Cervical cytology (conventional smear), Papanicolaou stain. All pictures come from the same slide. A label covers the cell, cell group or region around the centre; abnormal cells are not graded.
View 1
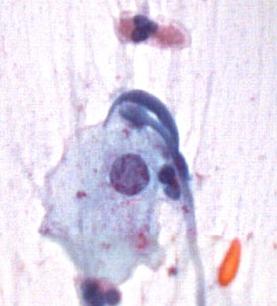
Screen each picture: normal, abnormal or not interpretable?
Interpretation: normal, NILM.
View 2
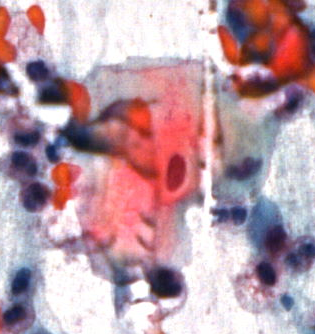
Normal, NILM.
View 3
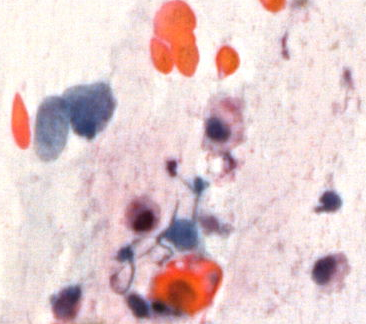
Not interpretable.
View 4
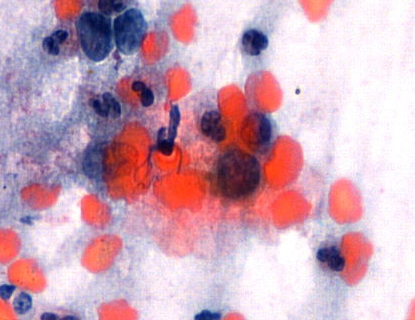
Classified as abnormal epithelial cells.